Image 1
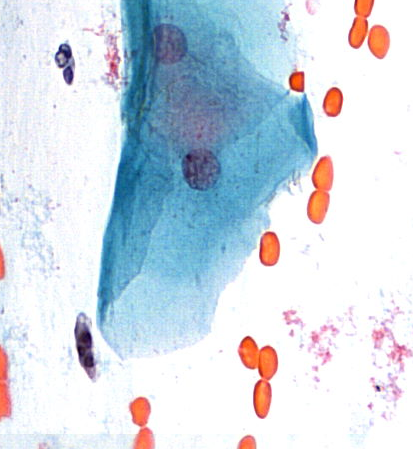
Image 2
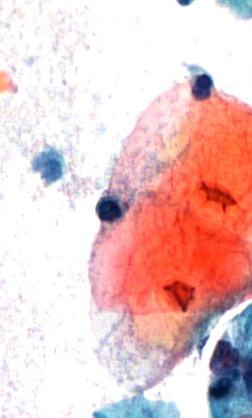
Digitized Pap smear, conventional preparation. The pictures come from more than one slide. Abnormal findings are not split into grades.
Image 1: normal cells (NILM)
Image 2: normal cells (NILM)